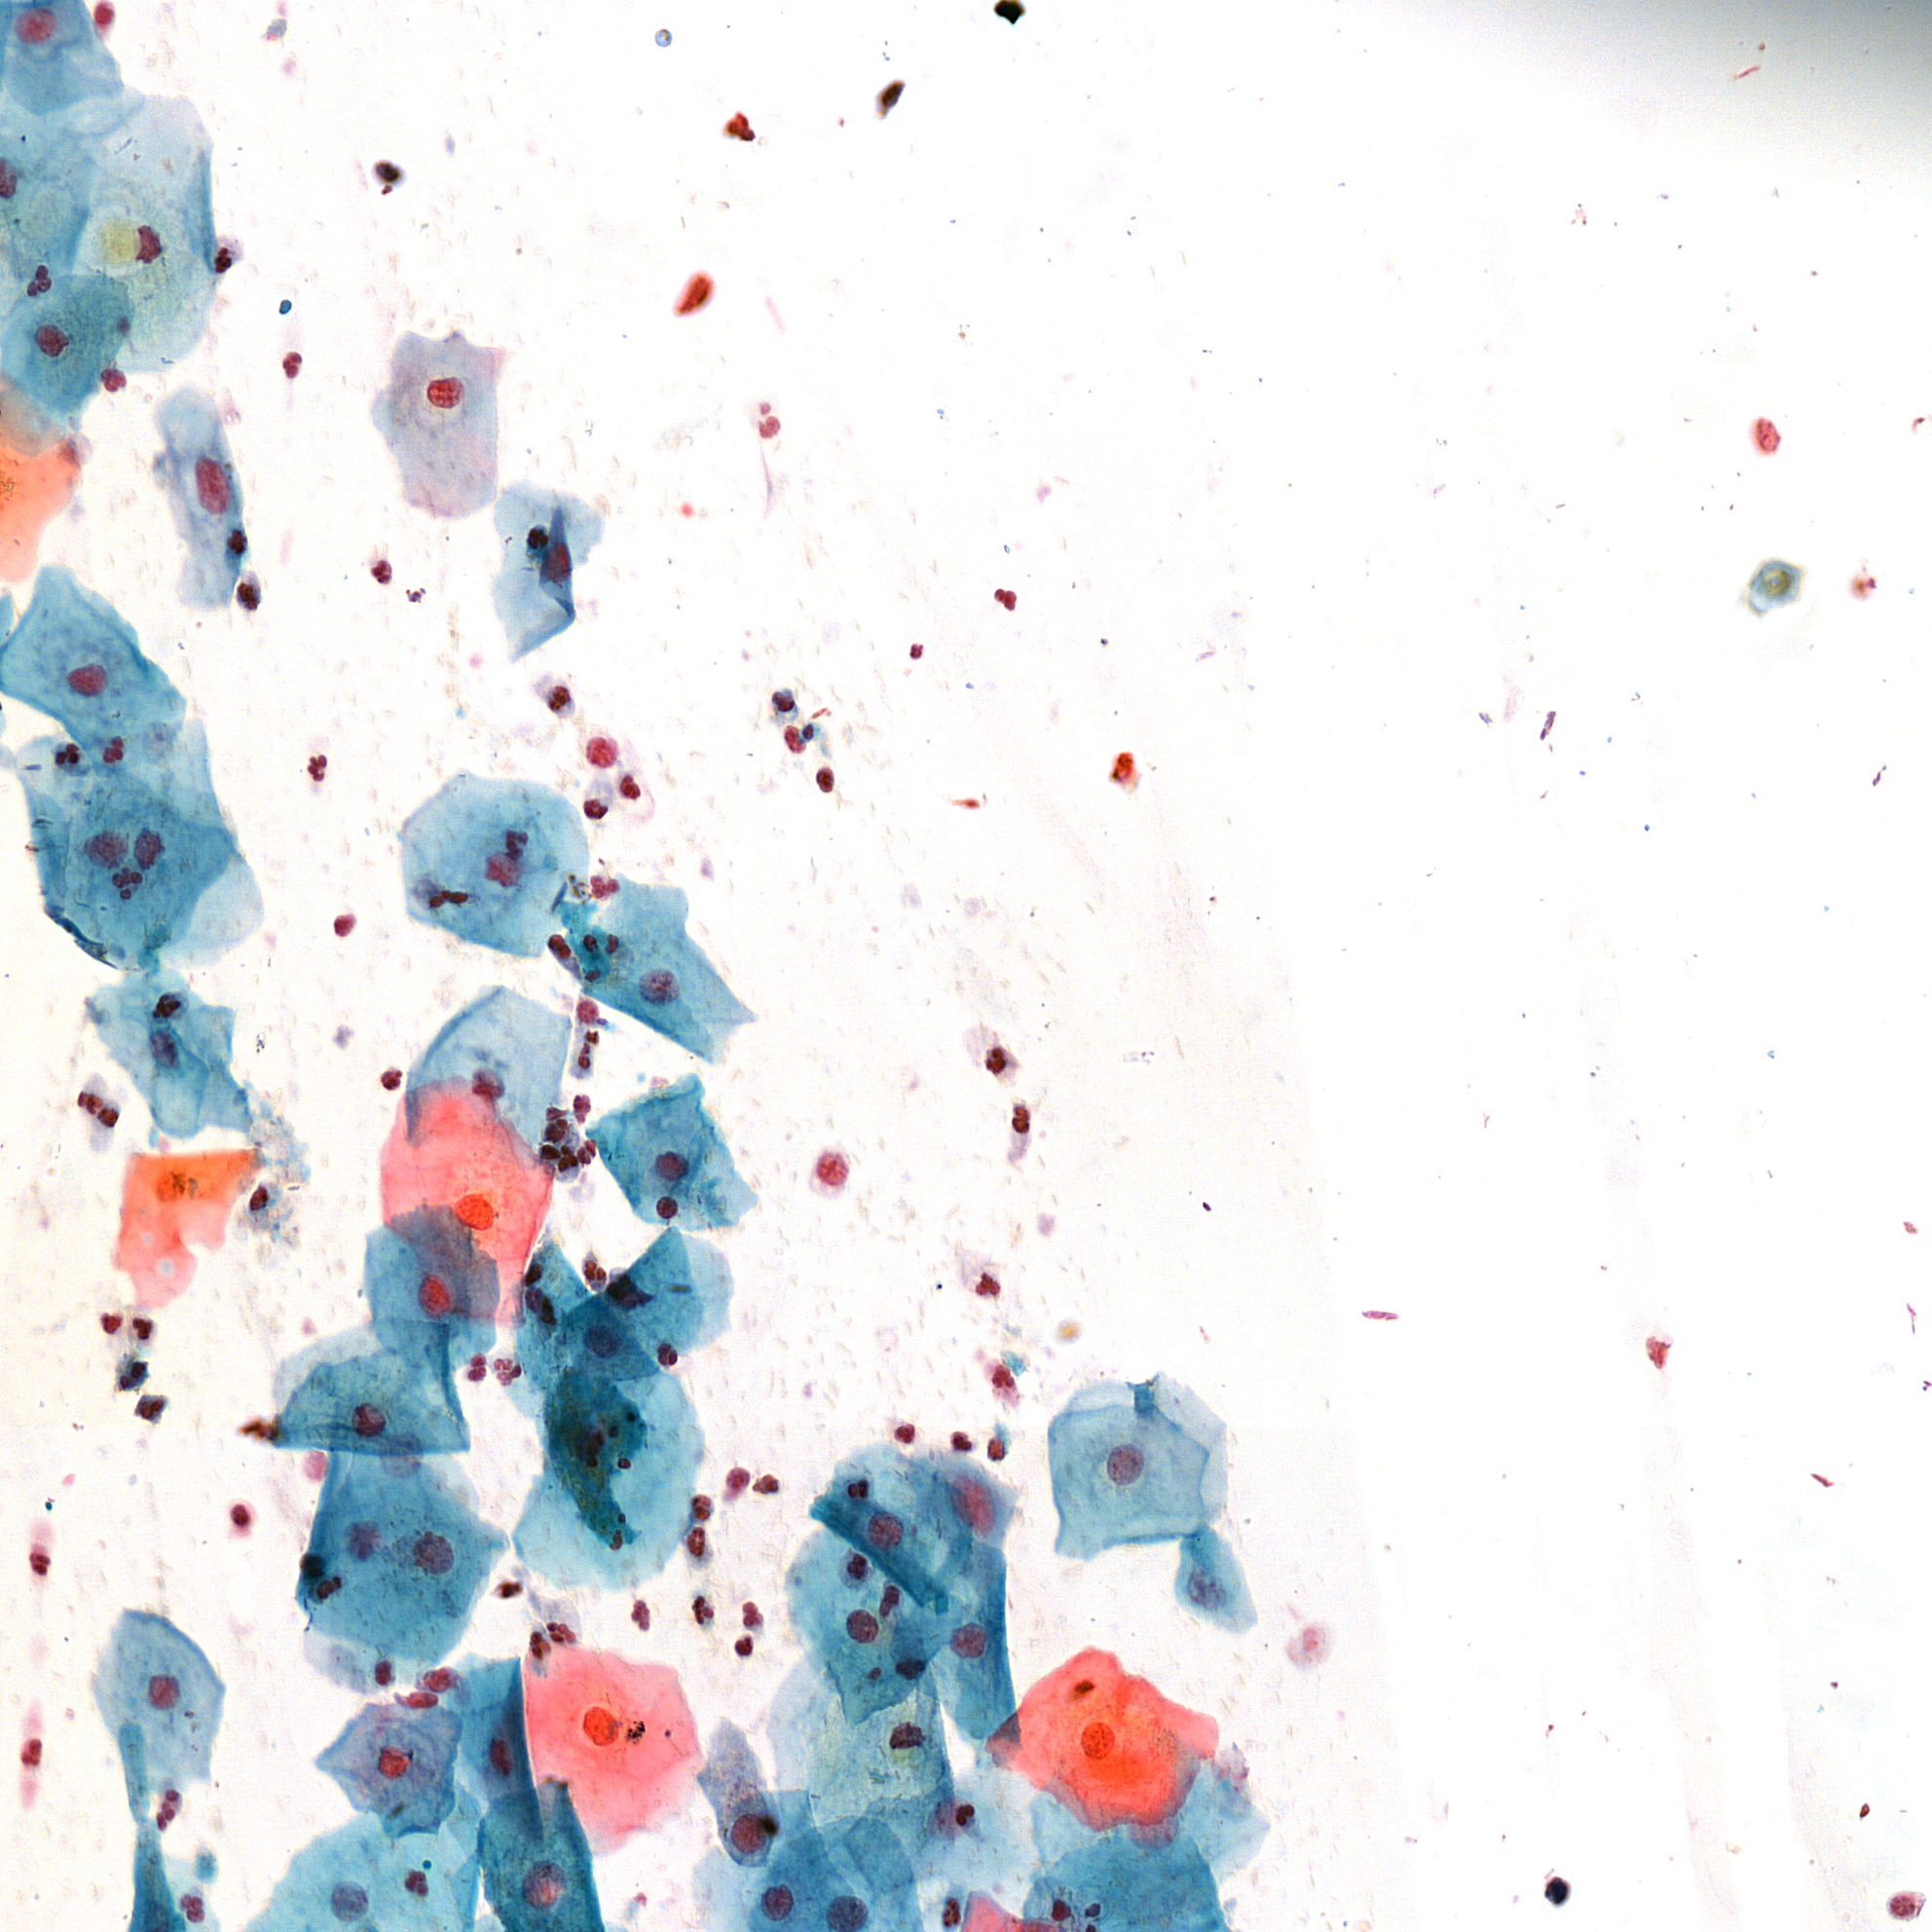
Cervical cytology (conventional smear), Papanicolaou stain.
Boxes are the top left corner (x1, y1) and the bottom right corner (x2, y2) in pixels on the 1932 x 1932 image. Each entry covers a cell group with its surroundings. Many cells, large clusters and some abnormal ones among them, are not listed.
Negative for intraepithelial lesion or malignancy (NILM) at x1=306, y1=671, x2=830, y2=1140
Negative for intraepithelial lesion or malignancy (NILM) at x1=6, y1=1520, x2=314, y2=1912